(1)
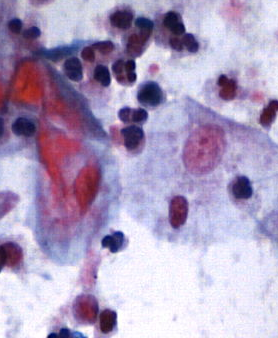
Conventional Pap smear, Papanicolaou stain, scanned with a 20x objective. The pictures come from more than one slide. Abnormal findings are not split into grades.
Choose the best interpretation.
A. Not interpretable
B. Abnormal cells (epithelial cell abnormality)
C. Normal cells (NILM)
B. Abnormal cells (epithelial cell abnormality)
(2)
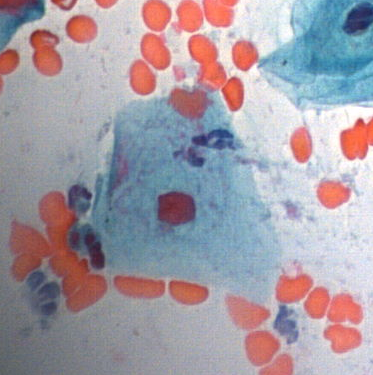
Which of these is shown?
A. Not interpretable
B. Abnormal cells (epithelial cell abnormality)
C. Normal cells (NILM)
C. Normal cells (NILM)
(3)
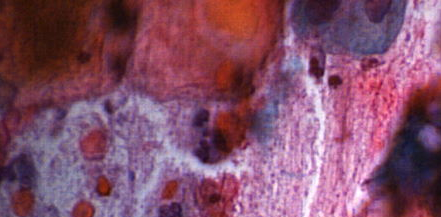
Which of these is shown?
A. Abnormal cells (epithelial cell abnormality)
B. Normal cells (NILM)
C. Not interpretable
C. Not interpretable